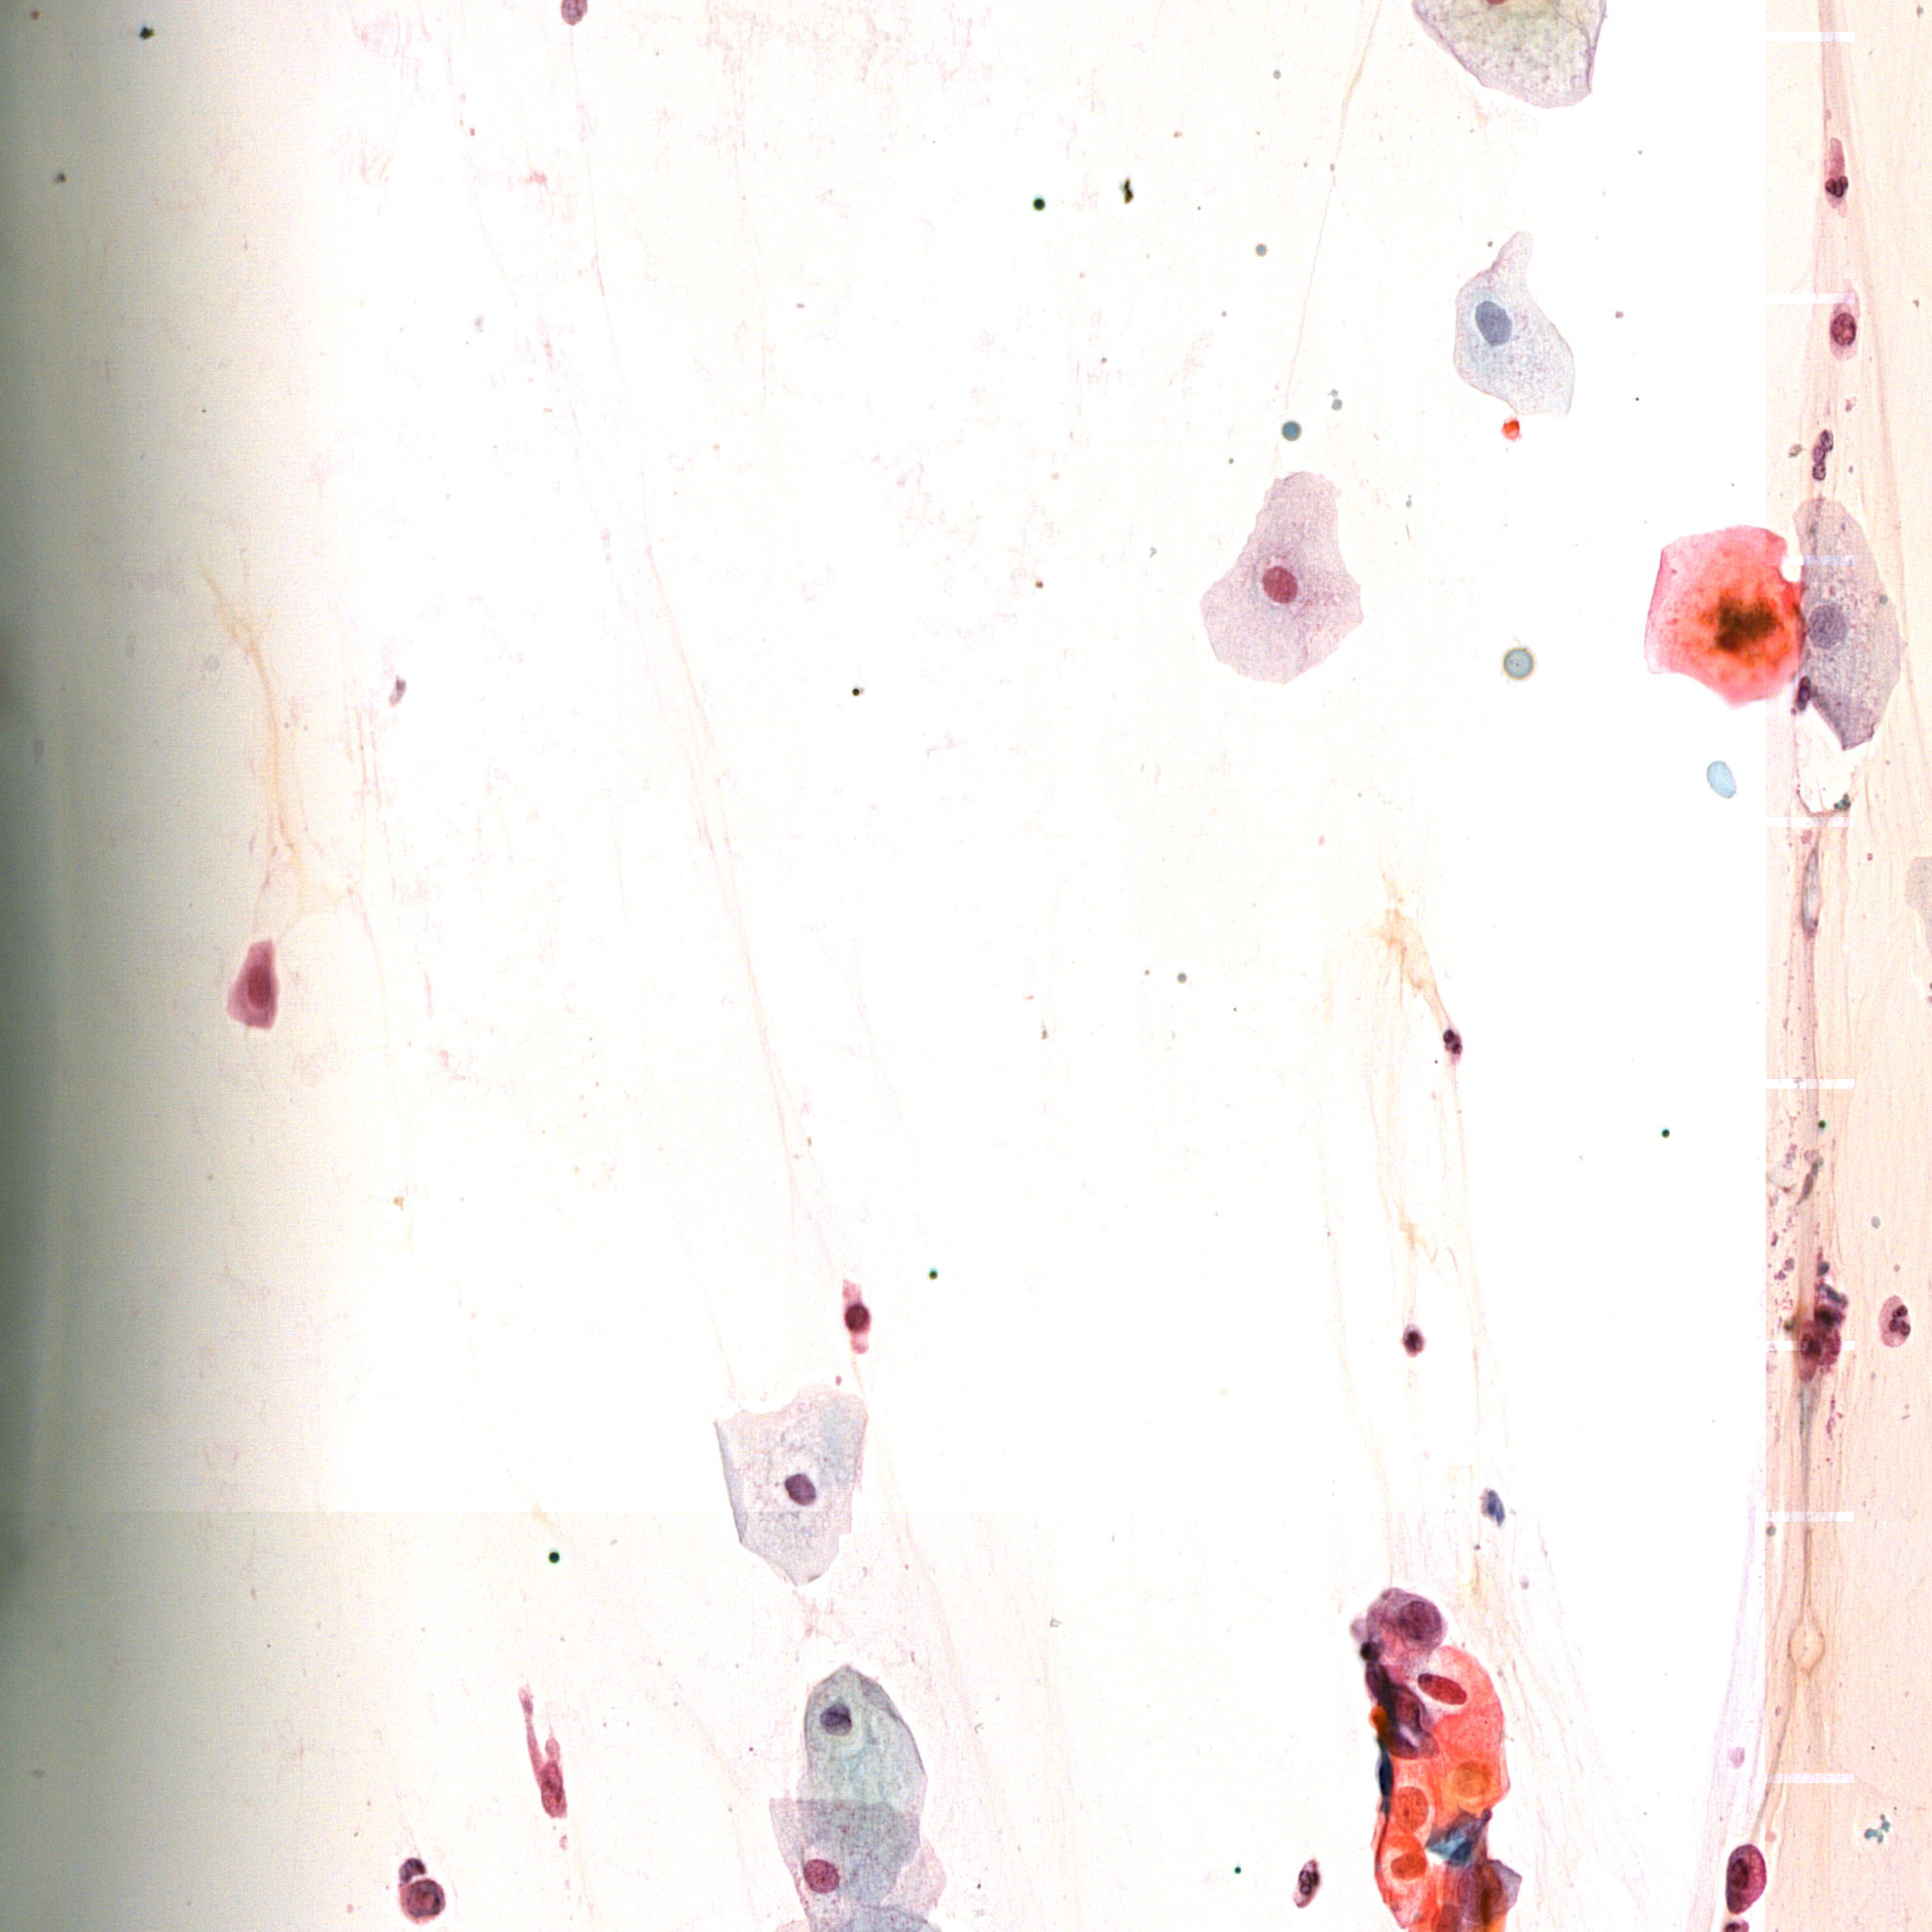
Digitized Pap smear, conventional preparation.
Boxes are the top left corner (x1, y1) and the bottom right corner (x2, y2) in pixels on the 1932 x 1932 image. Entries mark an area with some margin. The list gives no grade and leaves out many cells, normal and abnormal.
Abnormal cells (epithelial cell abnormality) at x1=1263, y1=1498, x2=1608, y2=1932